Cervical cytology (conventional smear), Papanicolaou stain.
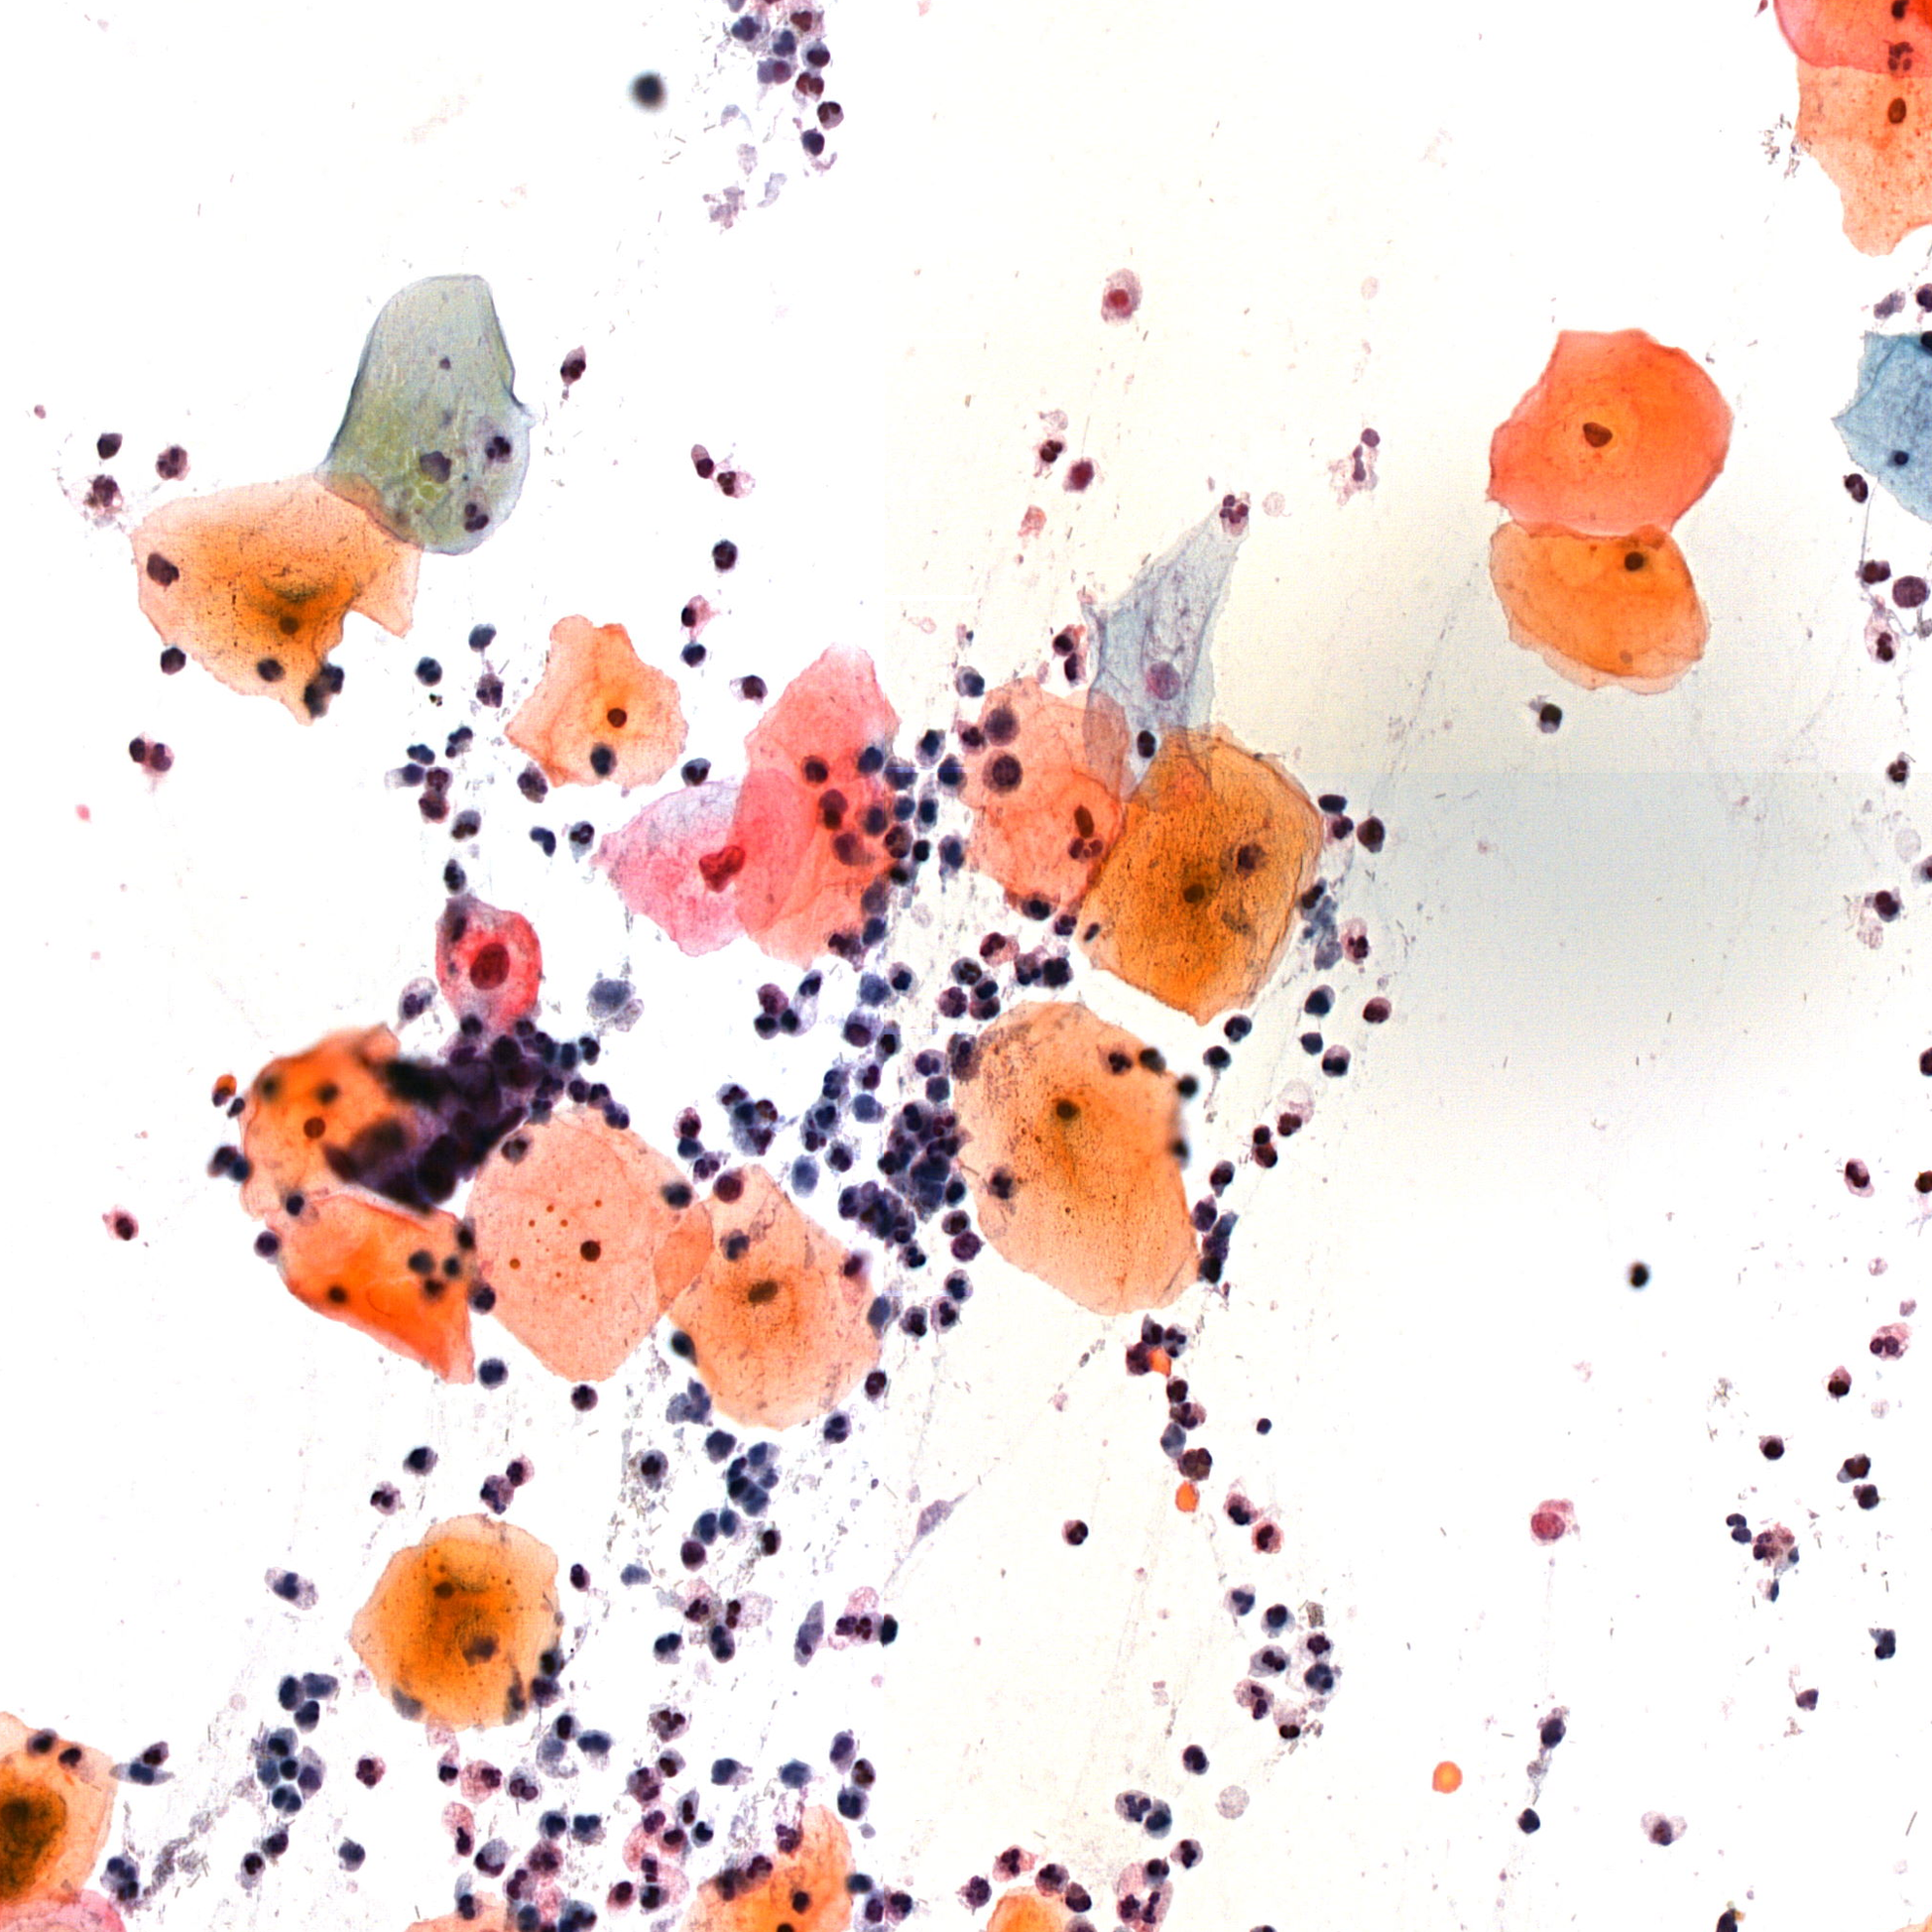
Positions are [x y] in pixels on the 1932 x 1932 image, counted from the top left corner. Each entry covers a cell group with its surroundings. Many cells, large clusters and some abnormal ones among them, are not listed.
Abnormal cells (epithelial cell abnormality): [492 961]
No epithelial abnormality (NILM): [1838 171]; [493 432]; [1615 514]; [256 612]; [1154 854]; [1078 1163]; [467 1625]